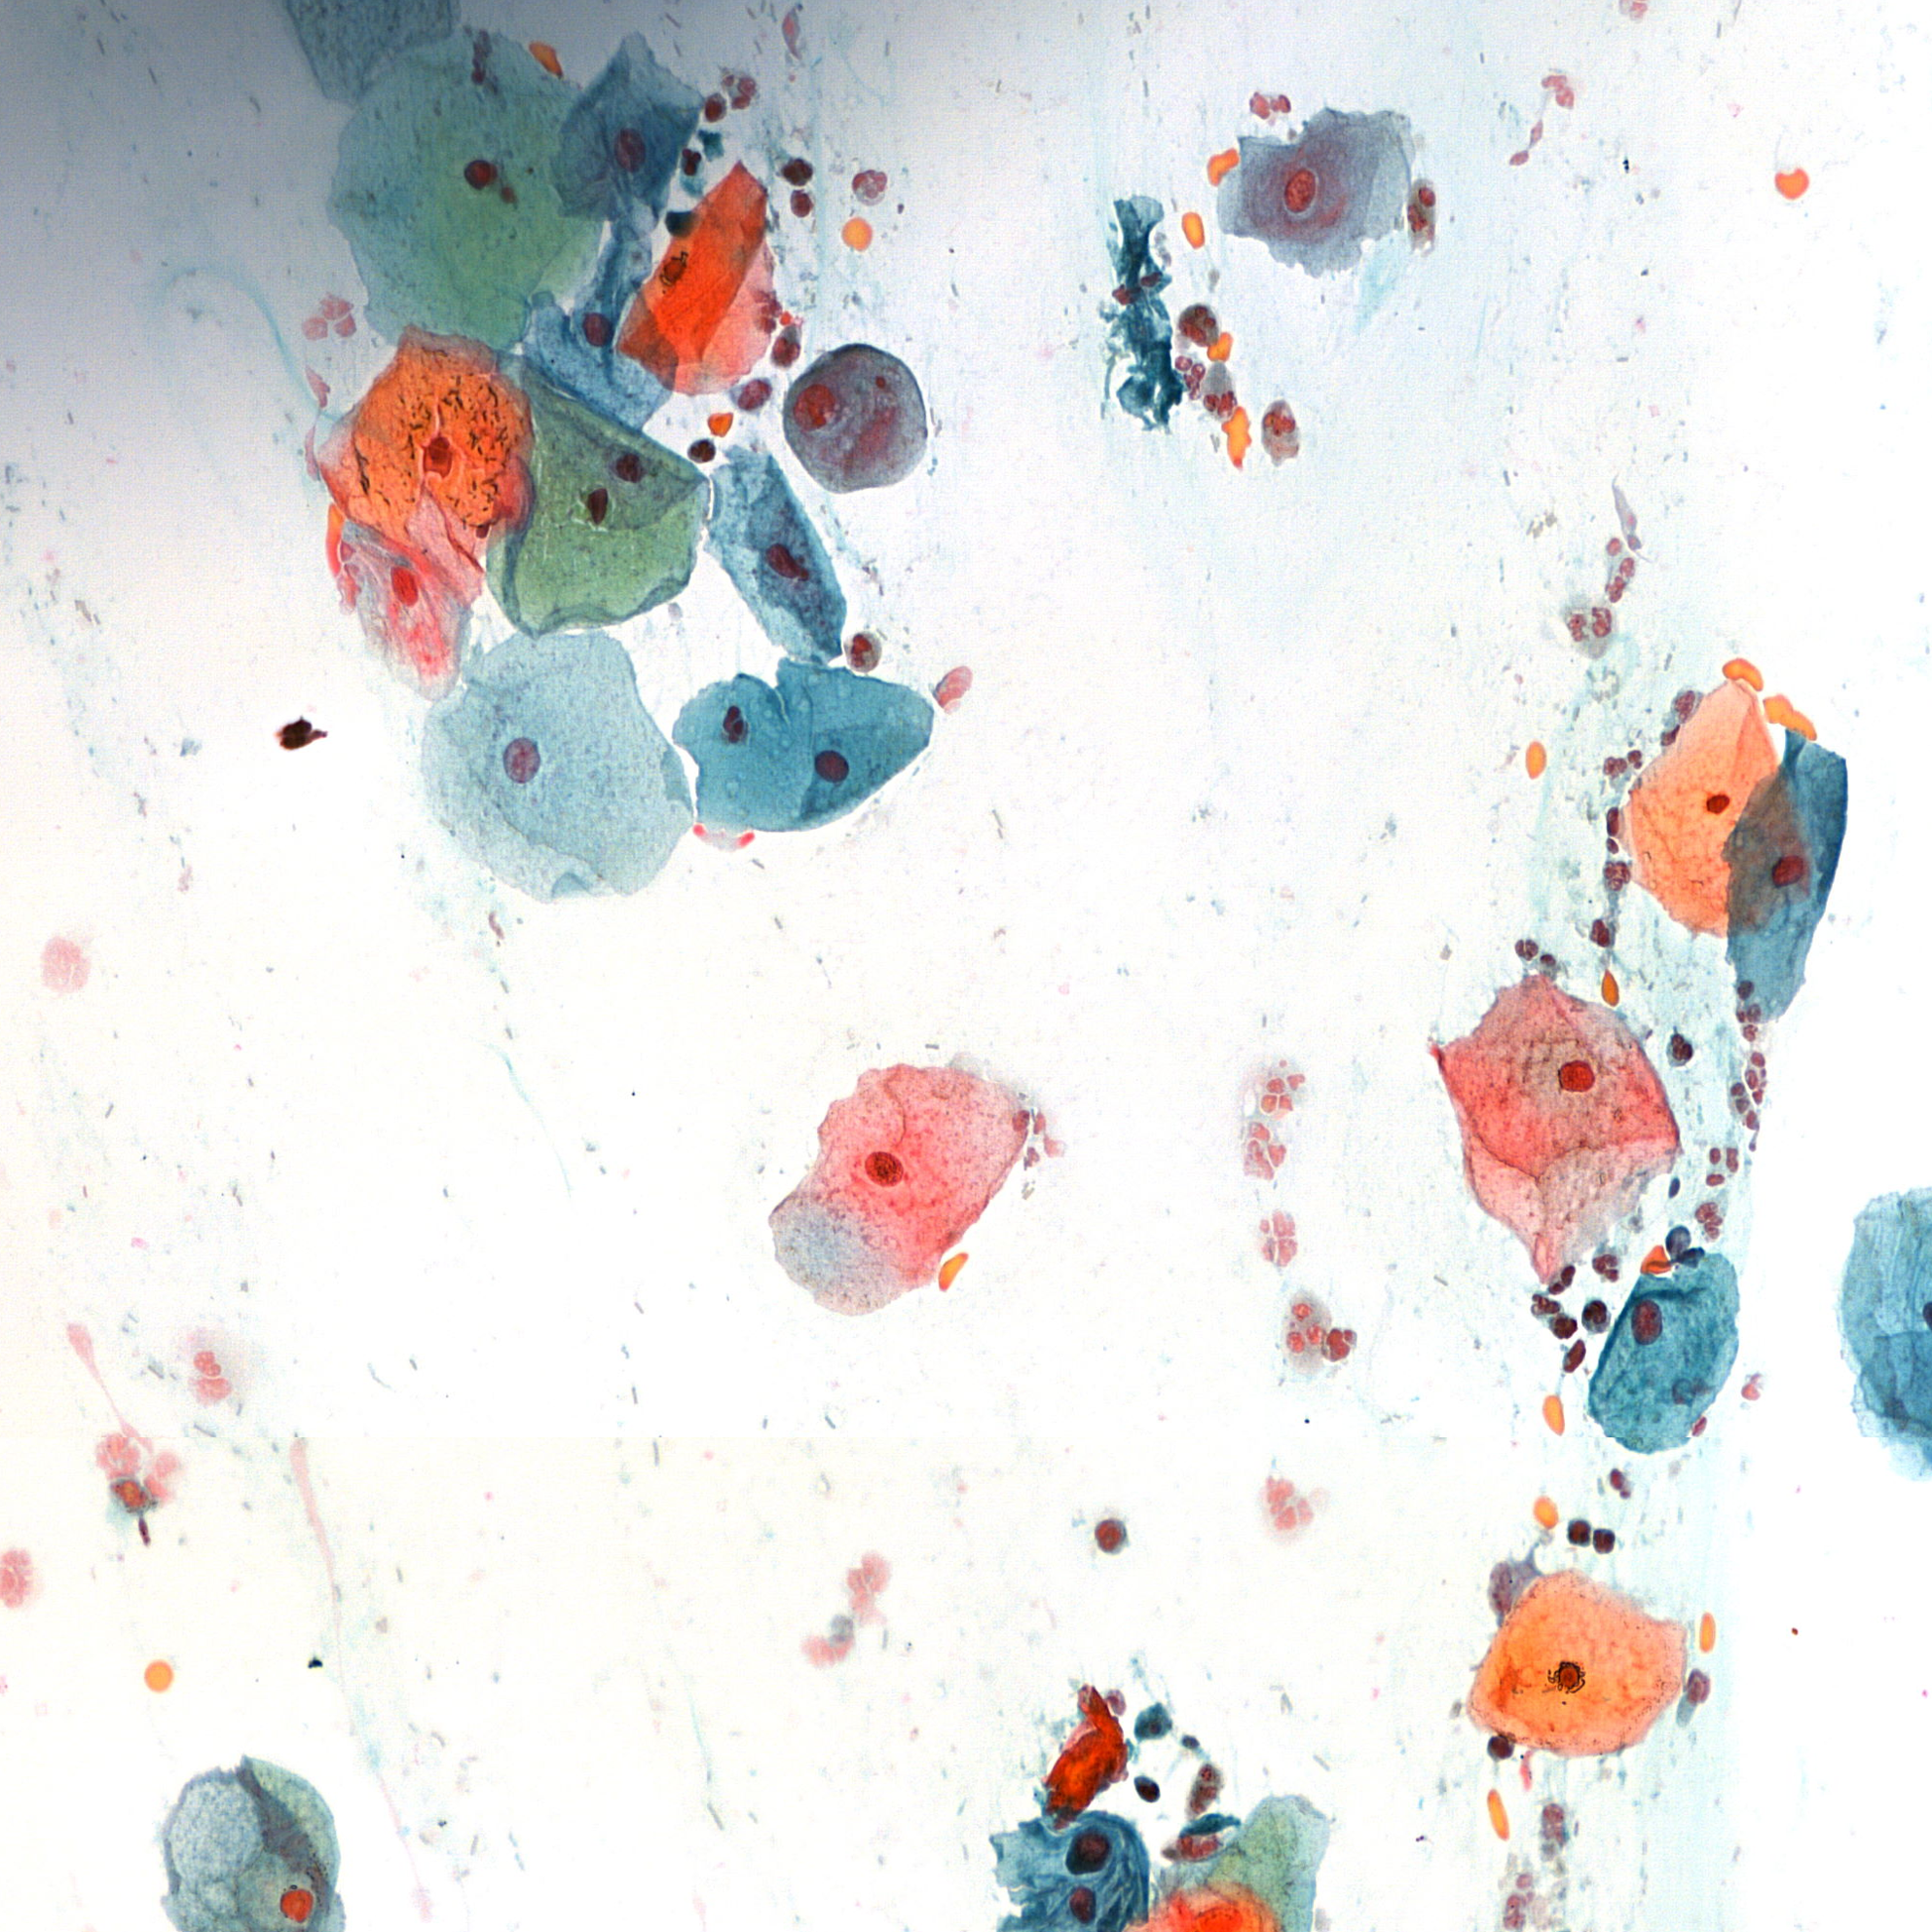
Conventional Pap smear, Papanicolaou stain, scanned with a 20x objective.
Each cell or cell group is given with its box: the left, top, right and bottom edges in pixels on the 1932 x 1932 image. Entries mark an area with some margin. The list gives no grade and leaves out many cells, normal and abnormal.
Abnormal epithelial cells: left=906, top=1718, right=1258, bottom=1932
Normal, NILM: left=1627, top=651, right=1931, bottom=1111